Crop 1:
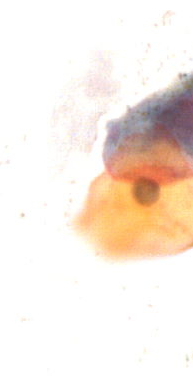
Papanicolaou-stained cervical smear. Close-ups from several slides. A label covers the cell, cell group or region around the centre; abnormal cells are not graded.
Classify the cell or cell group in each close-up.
Interpretation: normal cells (NILM).
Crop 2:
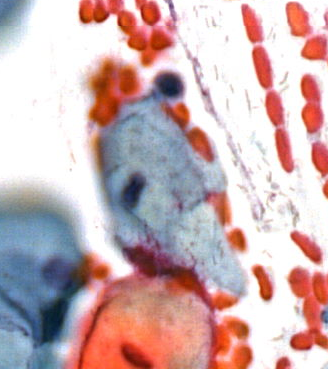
Classified as normal cells (NILM).
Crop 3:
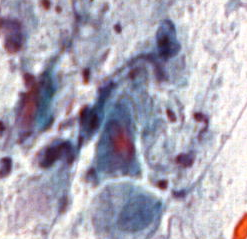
Not interpretable.
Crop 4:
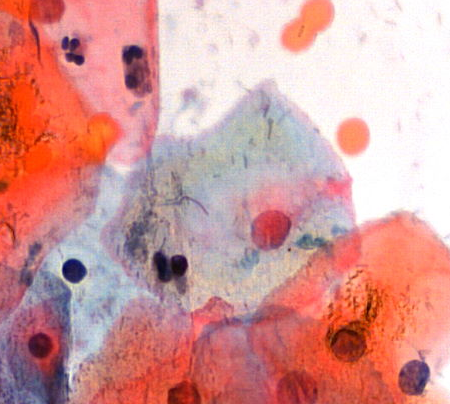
Seen here: normal cells (NILM).
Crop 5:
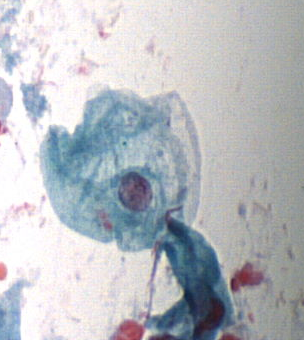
Interpretation: normal cells (NILM).